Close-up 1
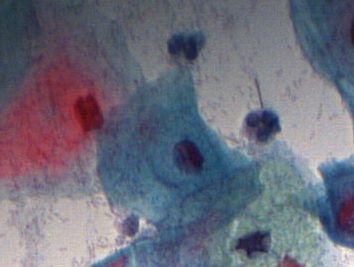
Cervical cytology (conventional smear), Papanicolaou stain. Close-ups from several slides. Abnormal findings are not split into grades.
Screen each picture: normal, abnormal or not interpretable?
Interpretation: normal cells (NILM).
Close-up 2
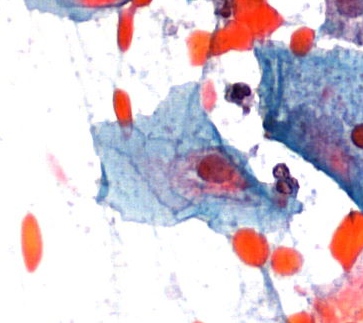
Normal cells (NILM).
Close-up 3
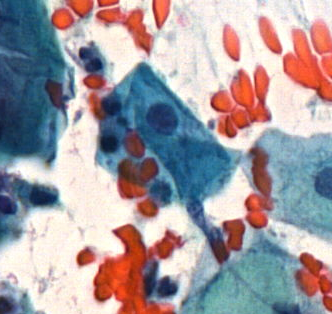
Classified as normal cells (NILM).
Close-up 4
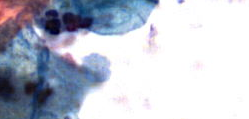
Read as unsuitable for assessment.
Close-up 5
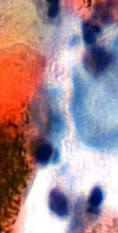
Unsuitable for assessment.
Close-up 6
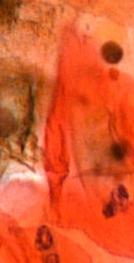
Classified as normal cells (NILM).